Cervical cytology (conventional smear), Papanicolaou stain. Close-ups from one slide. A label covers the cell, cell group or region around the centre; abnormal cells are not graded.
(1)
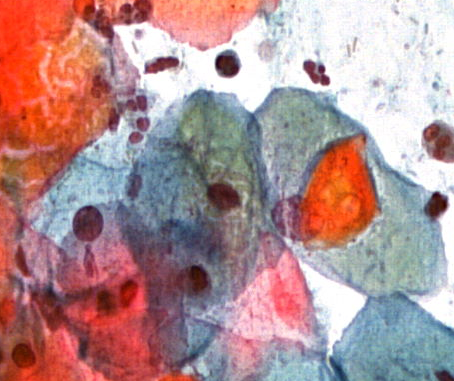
{"screening_result": "normal cells (NILM)"}
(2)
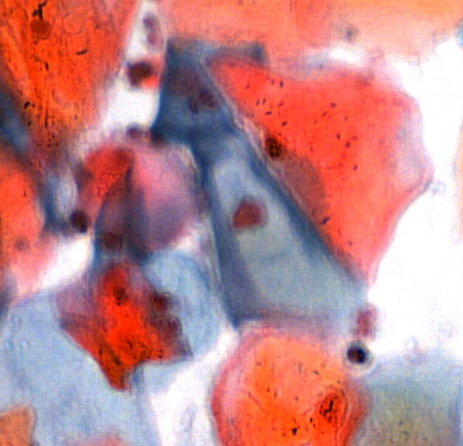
{"screening_result": "not interpretable"}